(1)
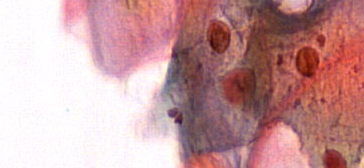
Cervical cytology (conventional smear), Papanicolaou stain.
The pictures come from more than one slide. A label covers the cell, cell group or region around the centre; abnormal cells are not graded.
Seen here: no epithelial abnormality (NILM).
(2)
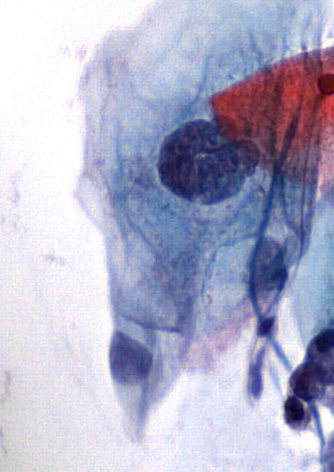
Classified as abnormal epithelial cells.
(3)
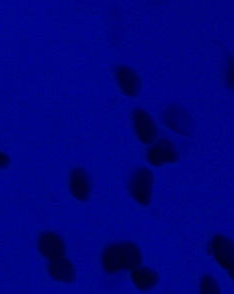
Read as unsuitable for assessment.
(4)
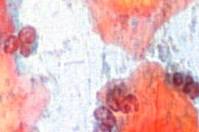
Seen here: unsuitable for assessment.